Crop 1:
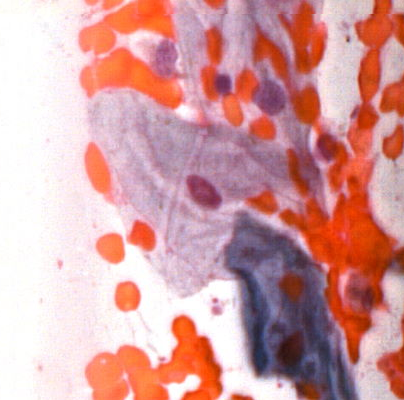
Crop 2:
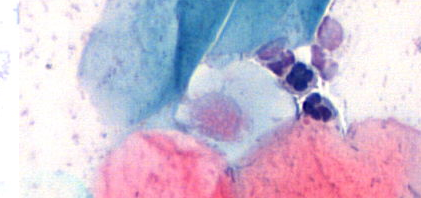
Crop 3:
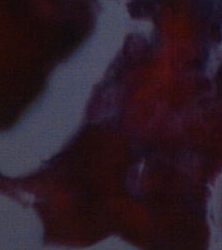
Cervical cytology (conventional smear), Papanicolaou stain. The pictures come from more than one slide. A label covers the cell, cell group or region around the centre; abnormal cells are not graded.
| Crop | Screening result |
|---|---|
| 1 | normal, NILM |
| 2 | abnormal epithelial cells |
| 3 | not interpretable |